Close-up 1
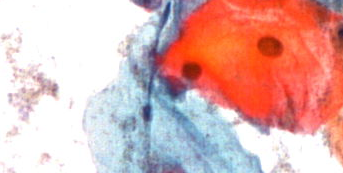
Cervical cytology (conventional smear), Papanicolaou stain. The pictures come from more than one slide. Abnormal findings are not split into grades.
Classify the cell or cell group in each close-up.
Negative for intraepithelial lesion or malignancy (NILM).
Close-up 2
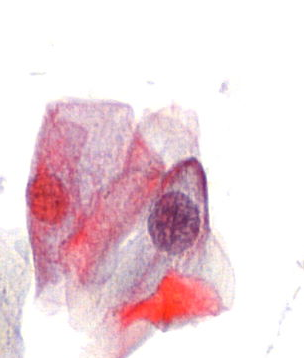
Read as abnormal cells (epithelial cell abnormality).
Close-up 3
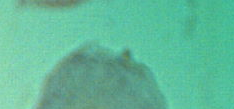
Read as not interpretable.